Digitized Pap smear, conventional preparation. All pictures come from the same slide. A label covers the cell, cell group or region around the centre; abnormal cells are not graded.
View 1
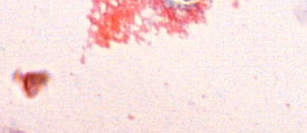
Interpretation: not suitable for evaluation.
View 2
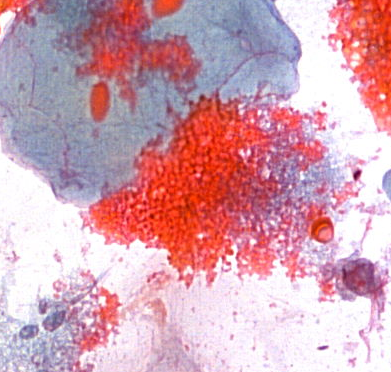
Not suitable for evaluation.
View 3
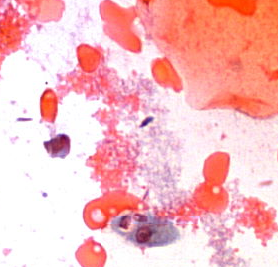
Seen here: not suitable for evaluation.